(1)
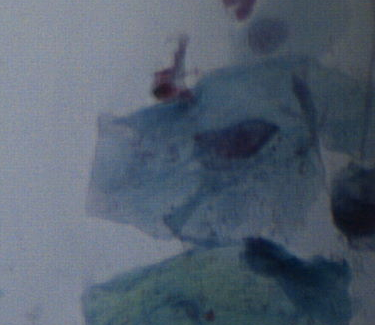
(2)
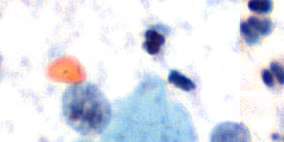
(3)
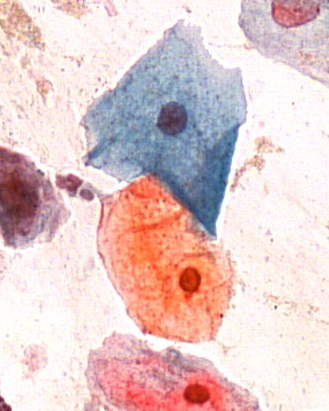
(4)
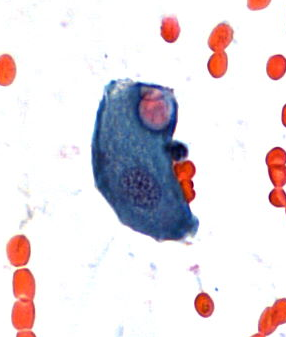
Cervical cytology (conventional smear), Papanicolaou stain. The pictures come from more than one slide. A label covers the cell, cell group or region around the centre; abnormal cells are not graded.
Image 1: abnormal cells (epithelial cell abnormality)
Image 2: unsuitable for assessment
Image 3: normal, NILM
Image 4: normal, NILM